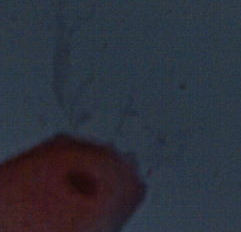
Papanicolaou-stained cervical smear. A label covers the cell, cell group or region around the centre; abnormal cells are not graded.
Interpretation: no epithelial abnormality (NILM).